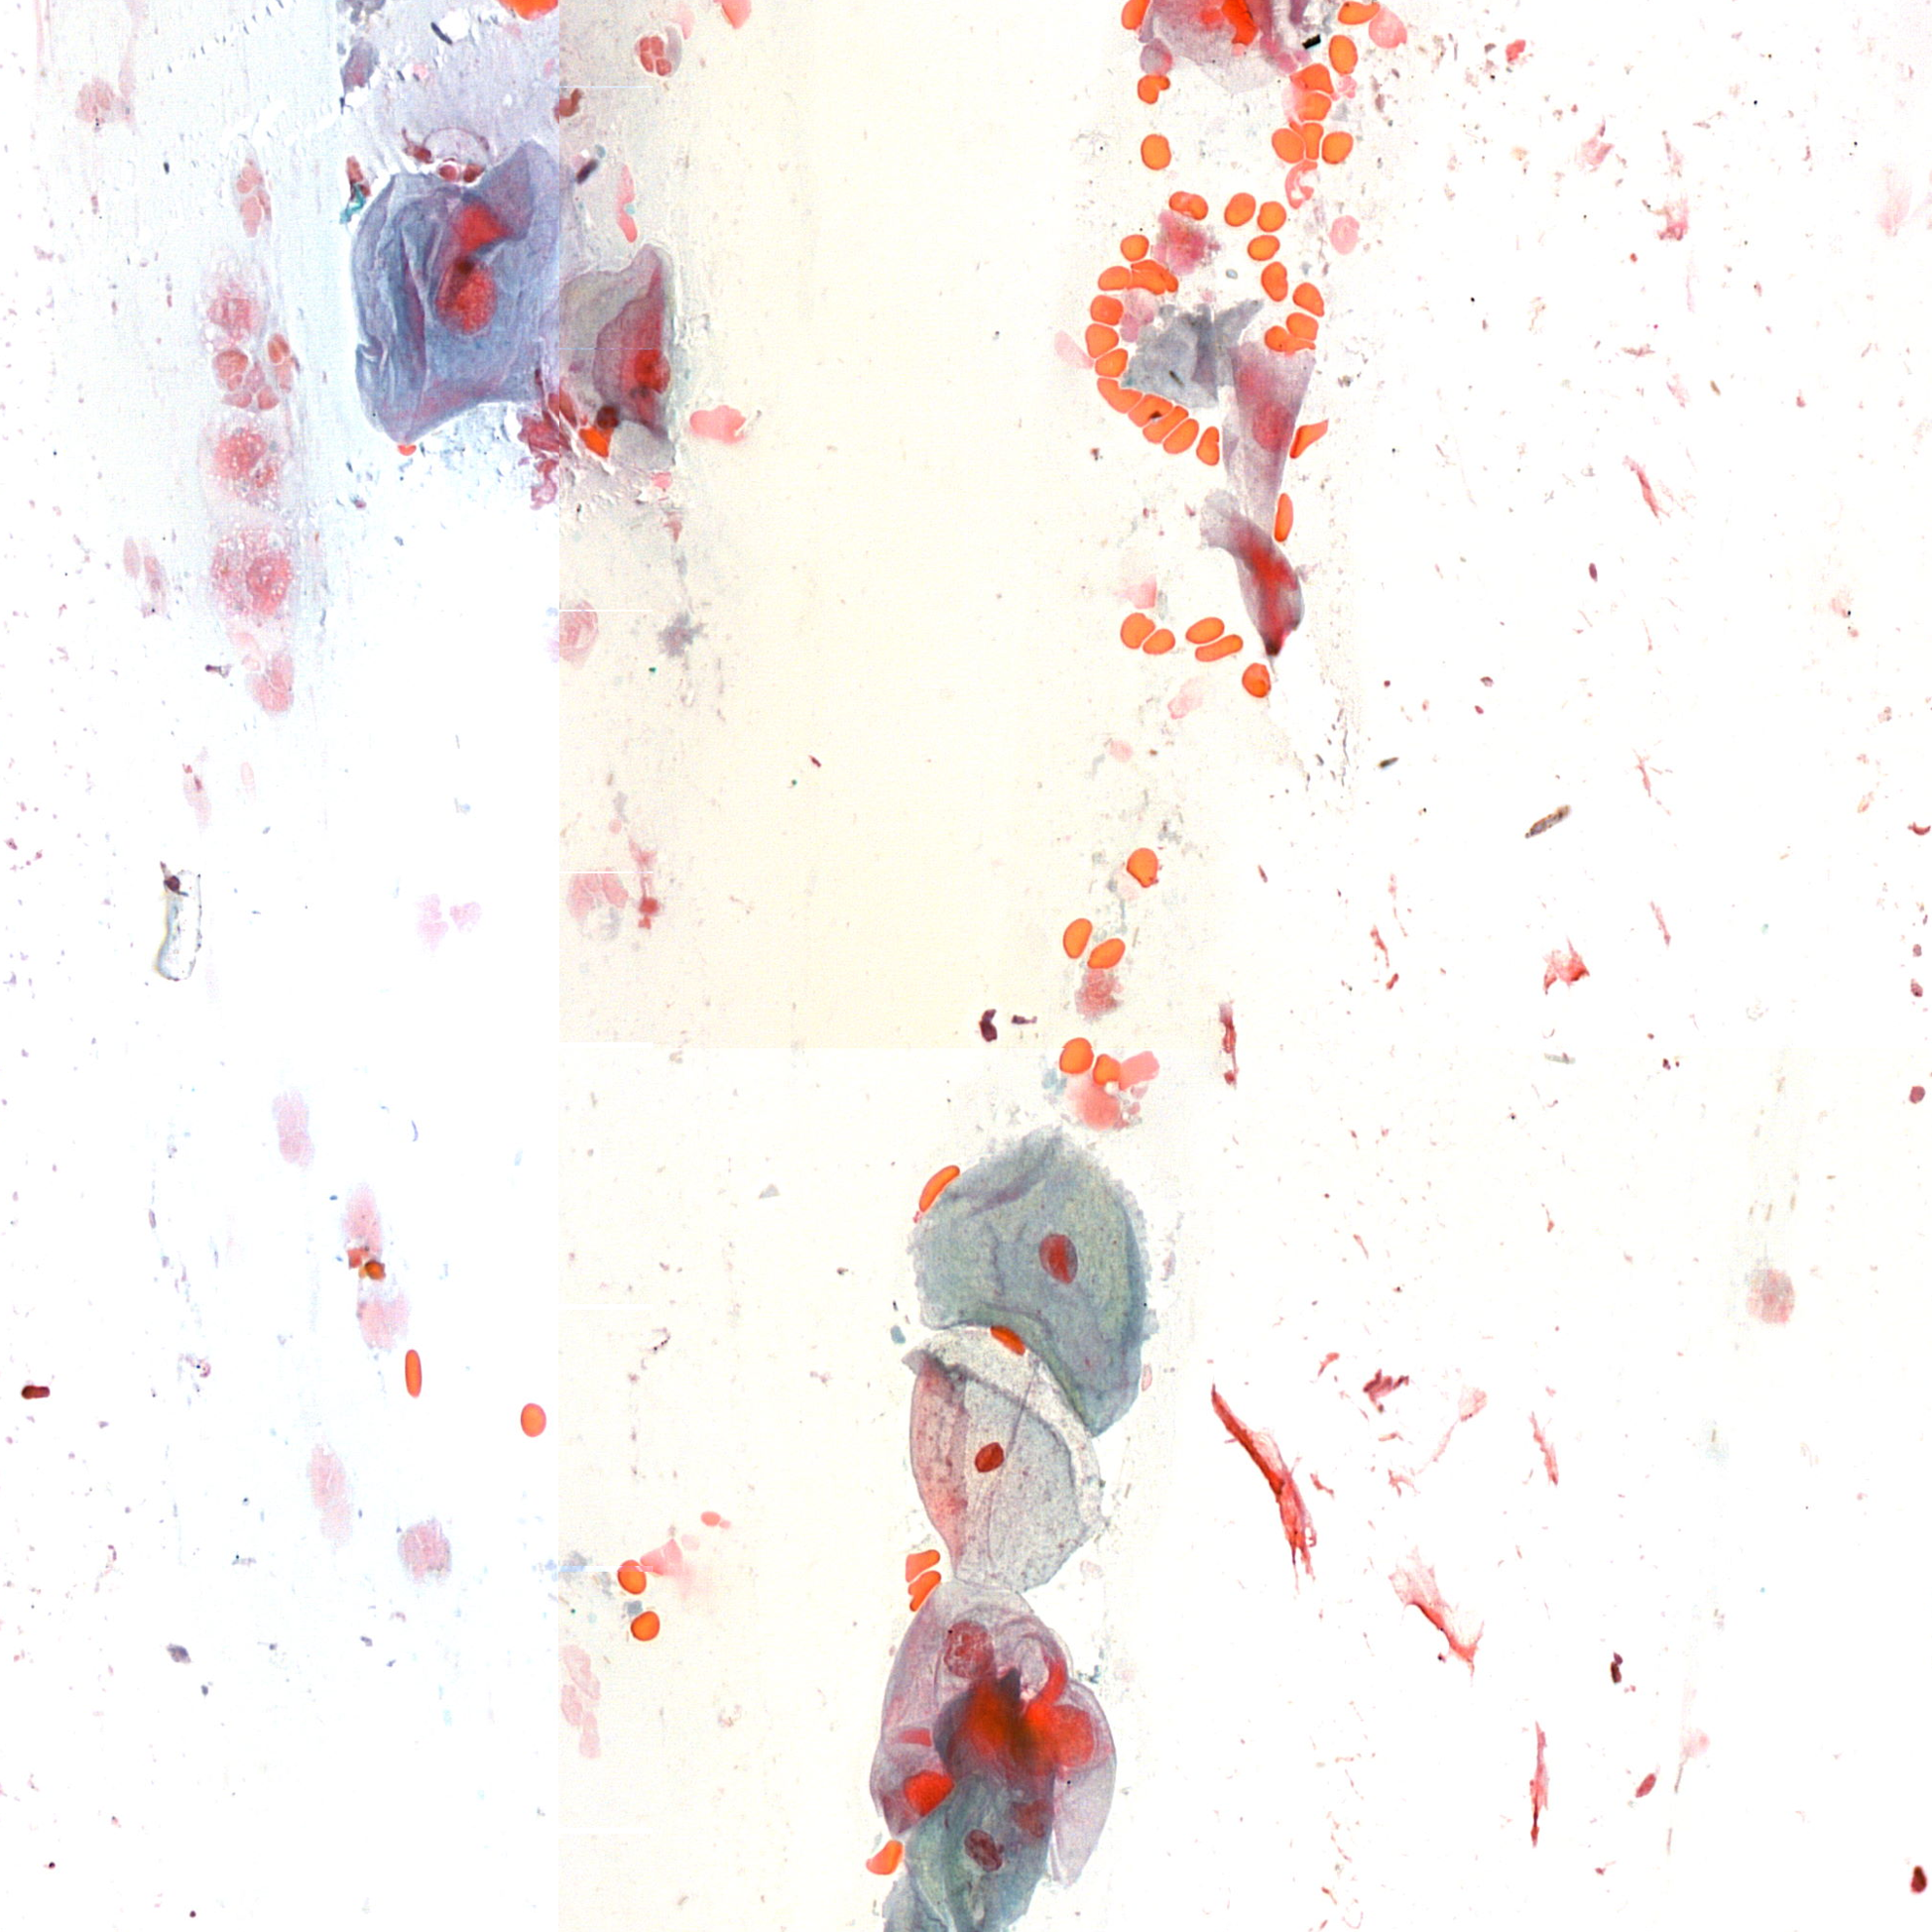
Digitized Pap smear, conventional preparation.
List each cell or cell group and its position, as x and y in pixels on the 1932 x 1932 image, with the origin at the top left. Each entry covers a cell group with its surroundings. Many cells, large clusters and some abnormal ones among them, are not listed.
1. Epithelial cell abnormality: x=512, y=295
2. No epithelial abnormality (NILM): x=1034, y=1285
3. Epithelial cell abnormality: x=979, y=1713